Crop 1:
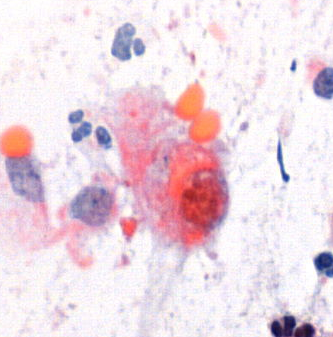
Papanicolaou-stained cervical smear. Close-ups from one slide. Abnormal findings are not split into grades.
Screening result: abnormal cells (epithelial cell abnormality)
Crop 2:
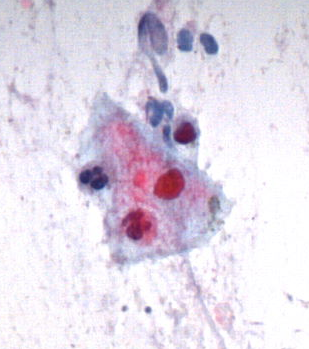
Screening result: unsuitable for assessment
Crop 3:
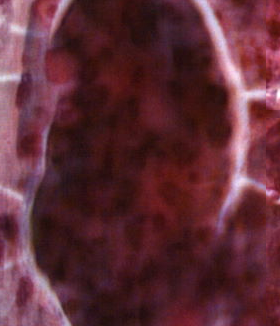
Screening result: unsuitable for assessment
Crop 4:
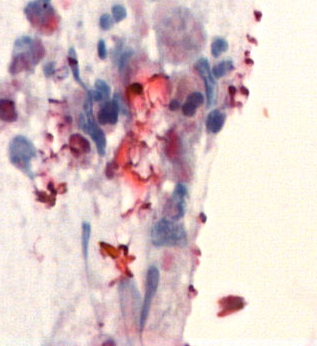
Screening result: unsuitable for assessment
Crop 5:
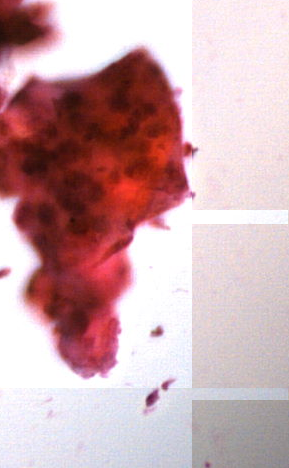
Screening result: unsuitable for assessment